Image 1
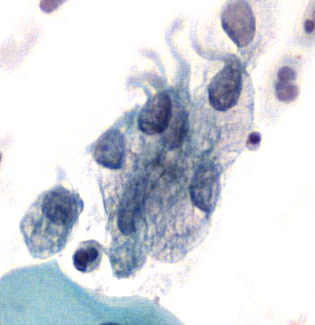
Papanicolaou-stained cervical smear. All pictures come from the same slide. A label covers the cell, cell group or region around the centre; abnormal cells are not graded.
Interpretation: no epithelial abnormality (NILM).
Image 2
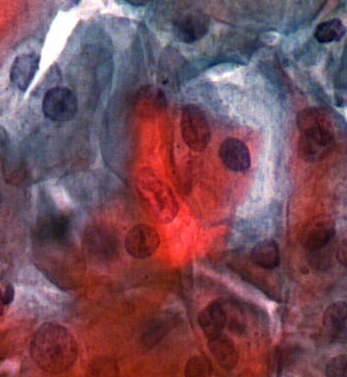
Interpretation: epithelial cell abnormality.
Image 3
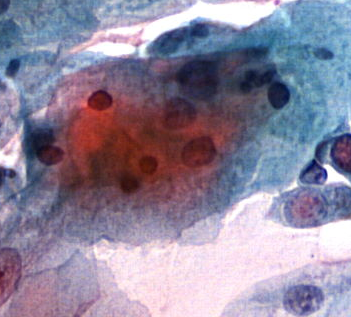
Interpretation: epithelial cell abnormality.
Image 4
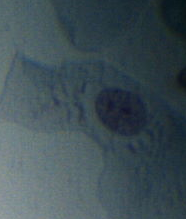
Interpretation: no epithelial abnormality (NILM).
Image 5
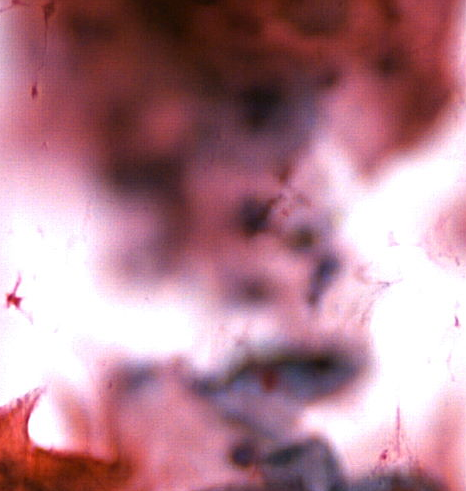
Seen here: not suitable for evaluation.